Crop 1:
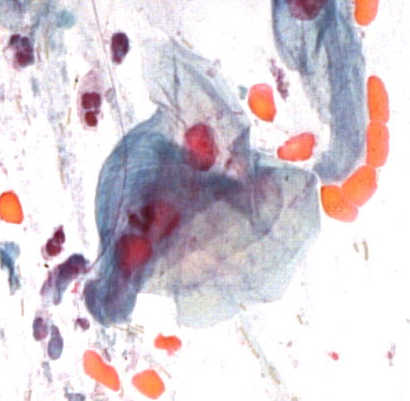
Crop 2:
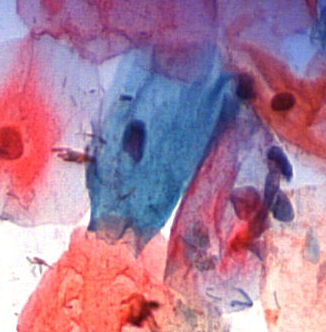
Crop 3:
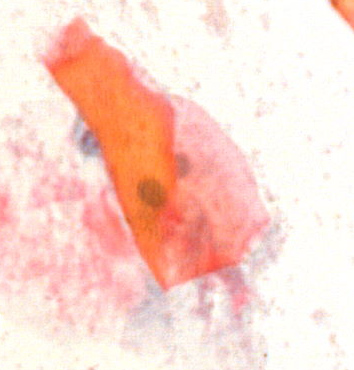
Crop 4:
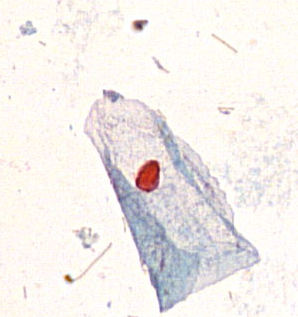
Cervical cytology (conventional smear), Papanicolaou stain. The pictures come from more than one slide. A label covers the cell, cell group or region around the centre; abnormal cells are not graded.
Crop 1: negative for intraepithelial lesion or malignancy (NILM)
Crop 2: negative for intraepithelial lesion or malignancy (NILM)
Crop 3: negative for intraepithelial lesion or malignancy (NILM)
Crop 4: negative for intraepithelial lesion or malignancy (NILM)